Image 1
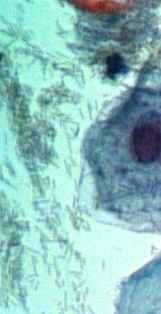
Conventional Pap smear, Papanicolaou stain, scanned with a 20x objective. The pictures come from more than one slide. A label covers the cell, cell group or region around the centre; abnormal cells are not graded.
Read as not interpretable.
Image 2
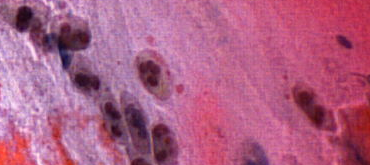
Read as not interpretable.
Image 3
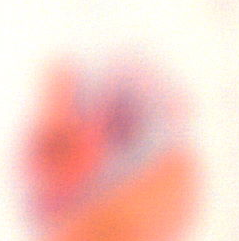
Seen here: not interpretable.
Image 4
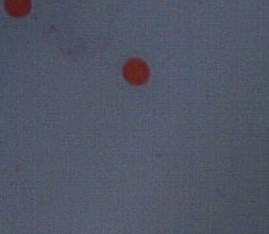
Seen here: not interpretable.
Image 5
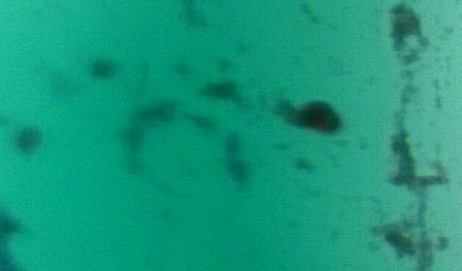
Not interpretable.